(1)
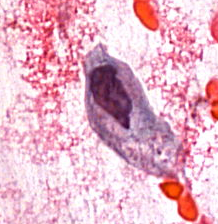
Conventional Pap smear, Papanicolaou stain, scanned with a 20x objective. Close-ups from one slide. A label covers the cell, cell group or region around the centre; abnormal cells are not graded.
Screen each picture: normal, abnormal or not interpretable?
Epithelial cell abnormality.
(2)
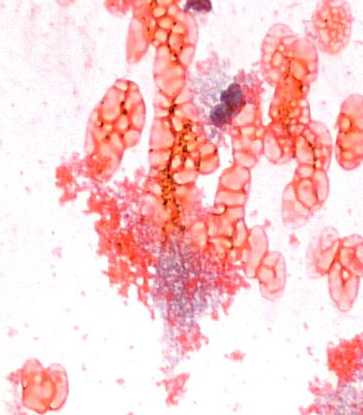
Read as not interpretable.
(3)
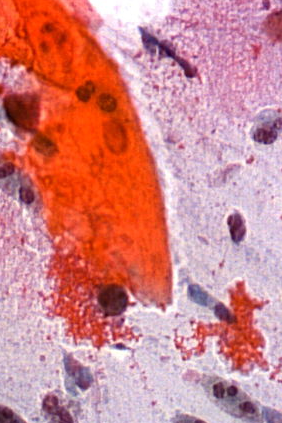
Read as not interpretable.
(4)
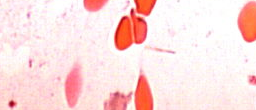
Read as not interpretable.
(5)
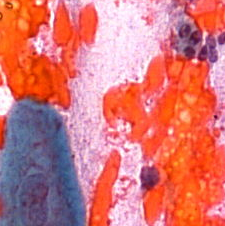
Epithelial cell abnormality.
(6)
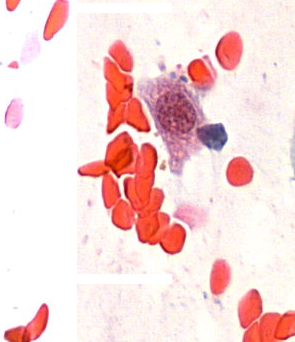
Classified as epithelial cell abnormality.
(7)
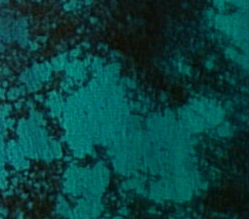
Read as not interpretable.
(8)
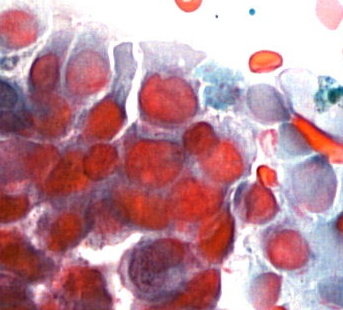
Interpretation: epithelial cell abnormality.